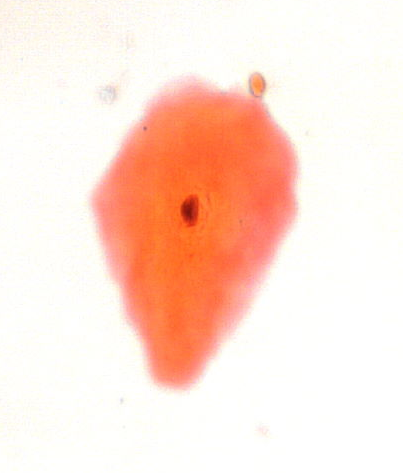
Papanicolaou-stained cervical smear.
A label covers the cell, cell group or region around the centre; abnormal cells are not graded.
Classified as negative for intraepithelial lesion or malignancy (NILM).